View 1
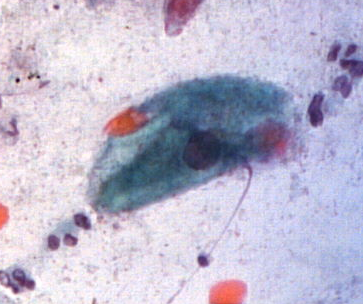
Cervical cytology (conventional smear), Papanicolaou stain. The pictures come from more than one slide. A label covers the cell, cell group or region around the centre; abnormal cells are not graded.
Interpretation: normal, NILM.
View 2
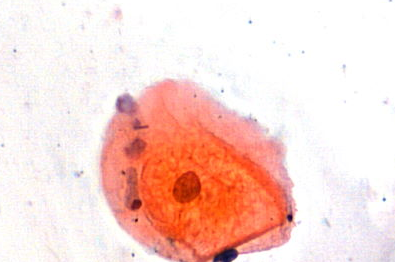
Classified as normal, NILM.
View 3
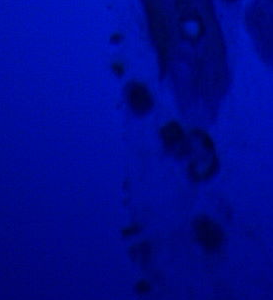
Classified as not interpretable.
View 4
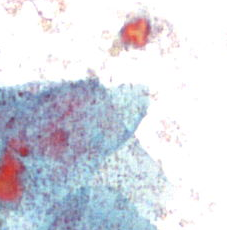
Read as not interpretable.
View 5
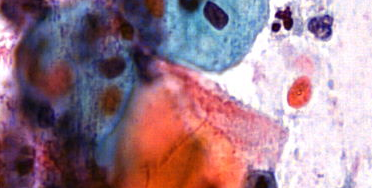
Read as not interpretable.
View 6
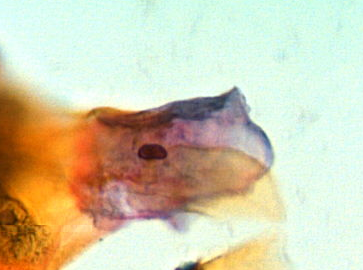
Seen here: normal, NILM.
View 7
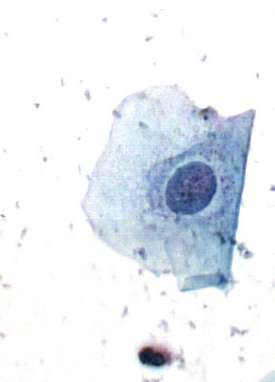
Read as epithelial cell abnormality.
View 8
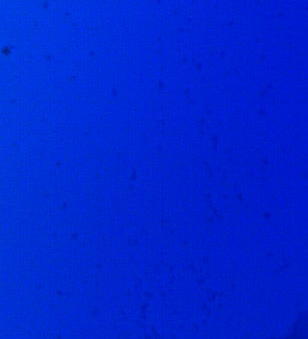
Interpretation: not interpretable.